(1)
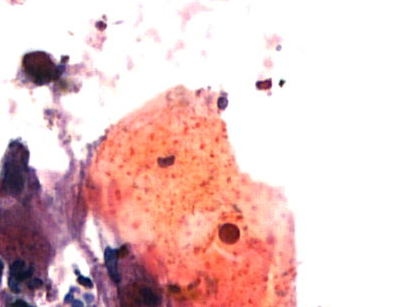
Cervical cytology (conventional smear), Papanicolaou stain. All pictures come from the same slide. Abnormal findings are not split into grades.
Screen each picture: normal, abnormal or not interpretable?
Classified as normal cells (NILM).
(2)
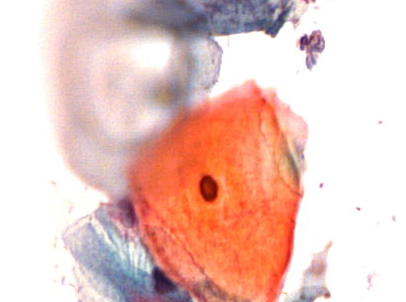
Read as normal cells (NILM).
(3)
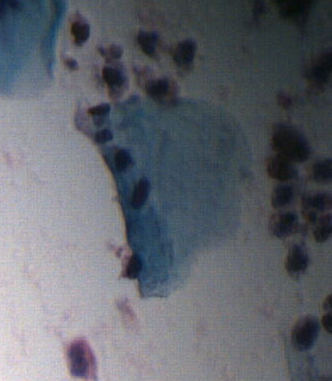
Seen here: normal cells (NILM).
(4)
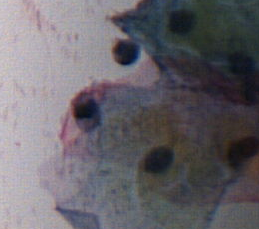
Read as normal cells (NILM).
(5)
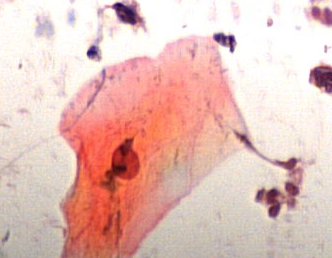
Normal cells (NILM).